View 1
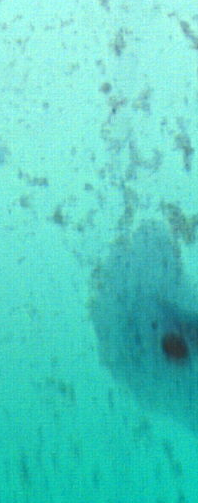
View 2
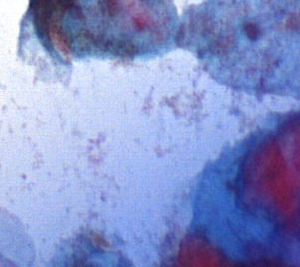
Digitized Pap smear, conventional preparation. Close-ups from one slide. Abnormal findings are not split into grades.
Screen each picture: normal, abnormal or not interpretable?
View 1: not interpretable
View 2: not interpretable